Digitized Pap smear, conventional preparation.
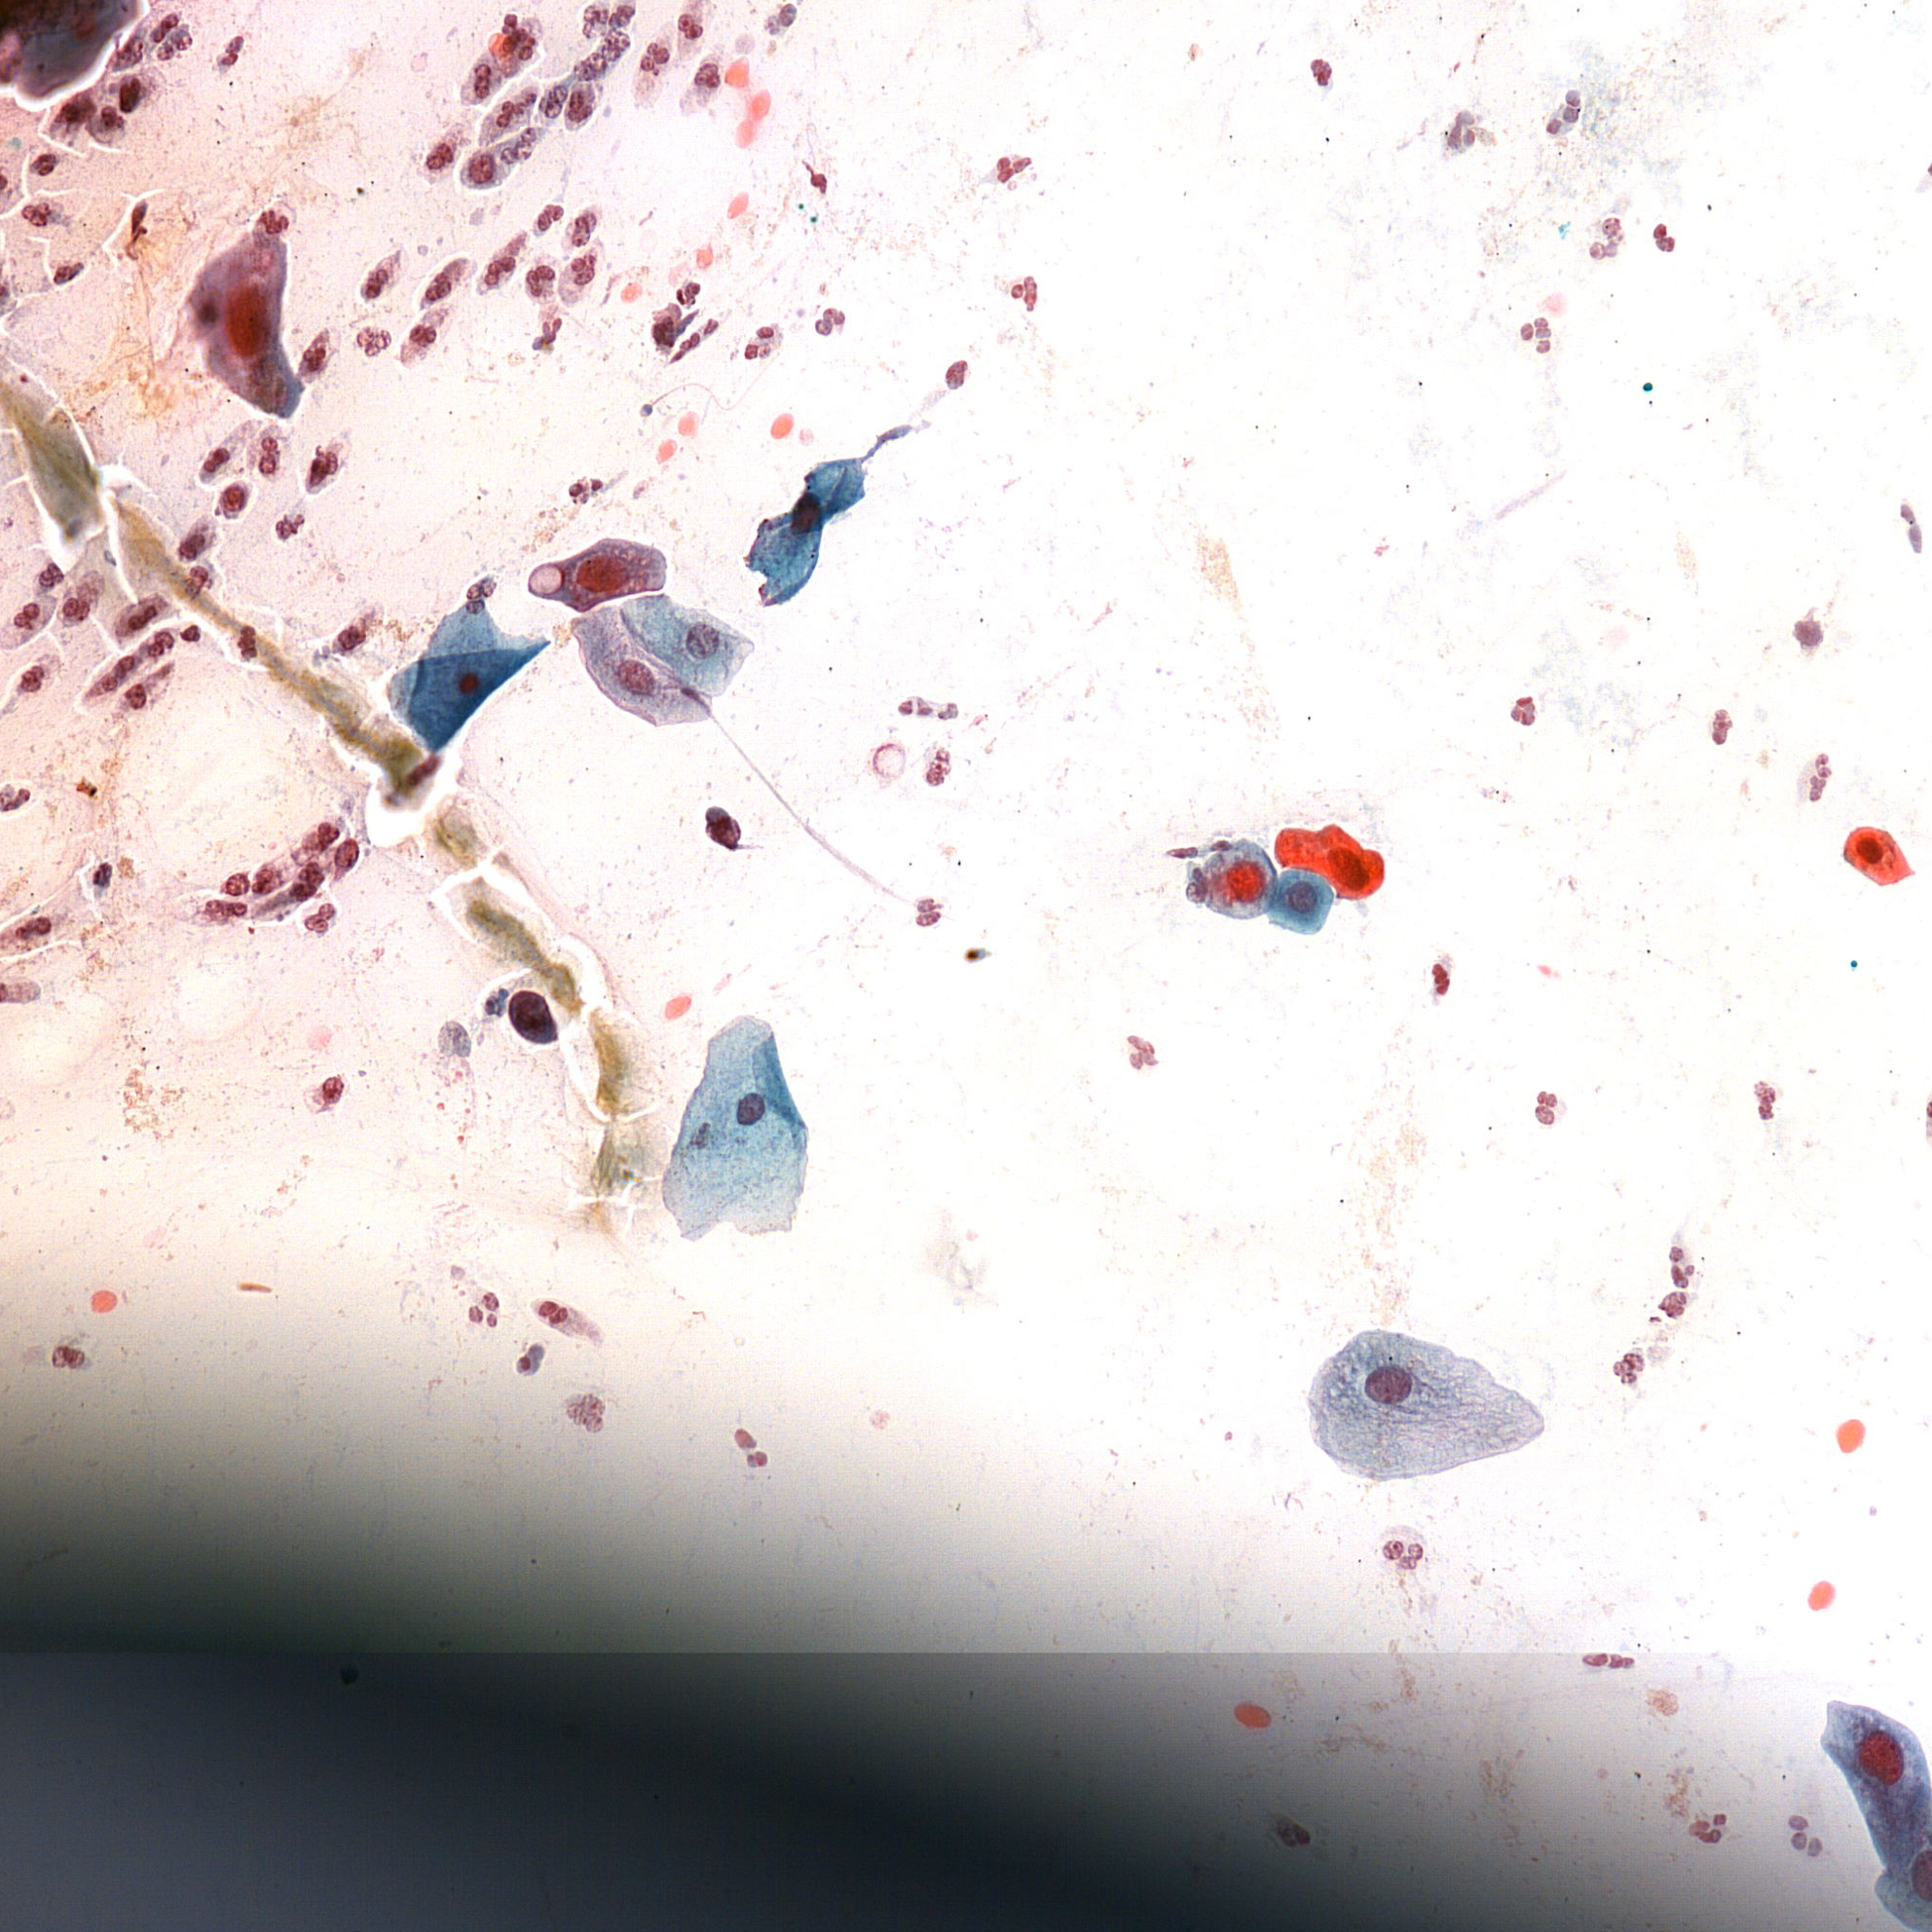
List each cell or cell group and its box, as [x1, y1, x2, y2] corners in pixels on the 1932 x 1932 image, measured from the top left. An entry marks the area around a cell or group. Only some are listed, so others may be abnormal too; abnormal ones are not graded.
Epithelial cell abnormality at [477, 454, 820, 819]
Epithelial cell abnormality at [1786, 1694, 1932, 1932]